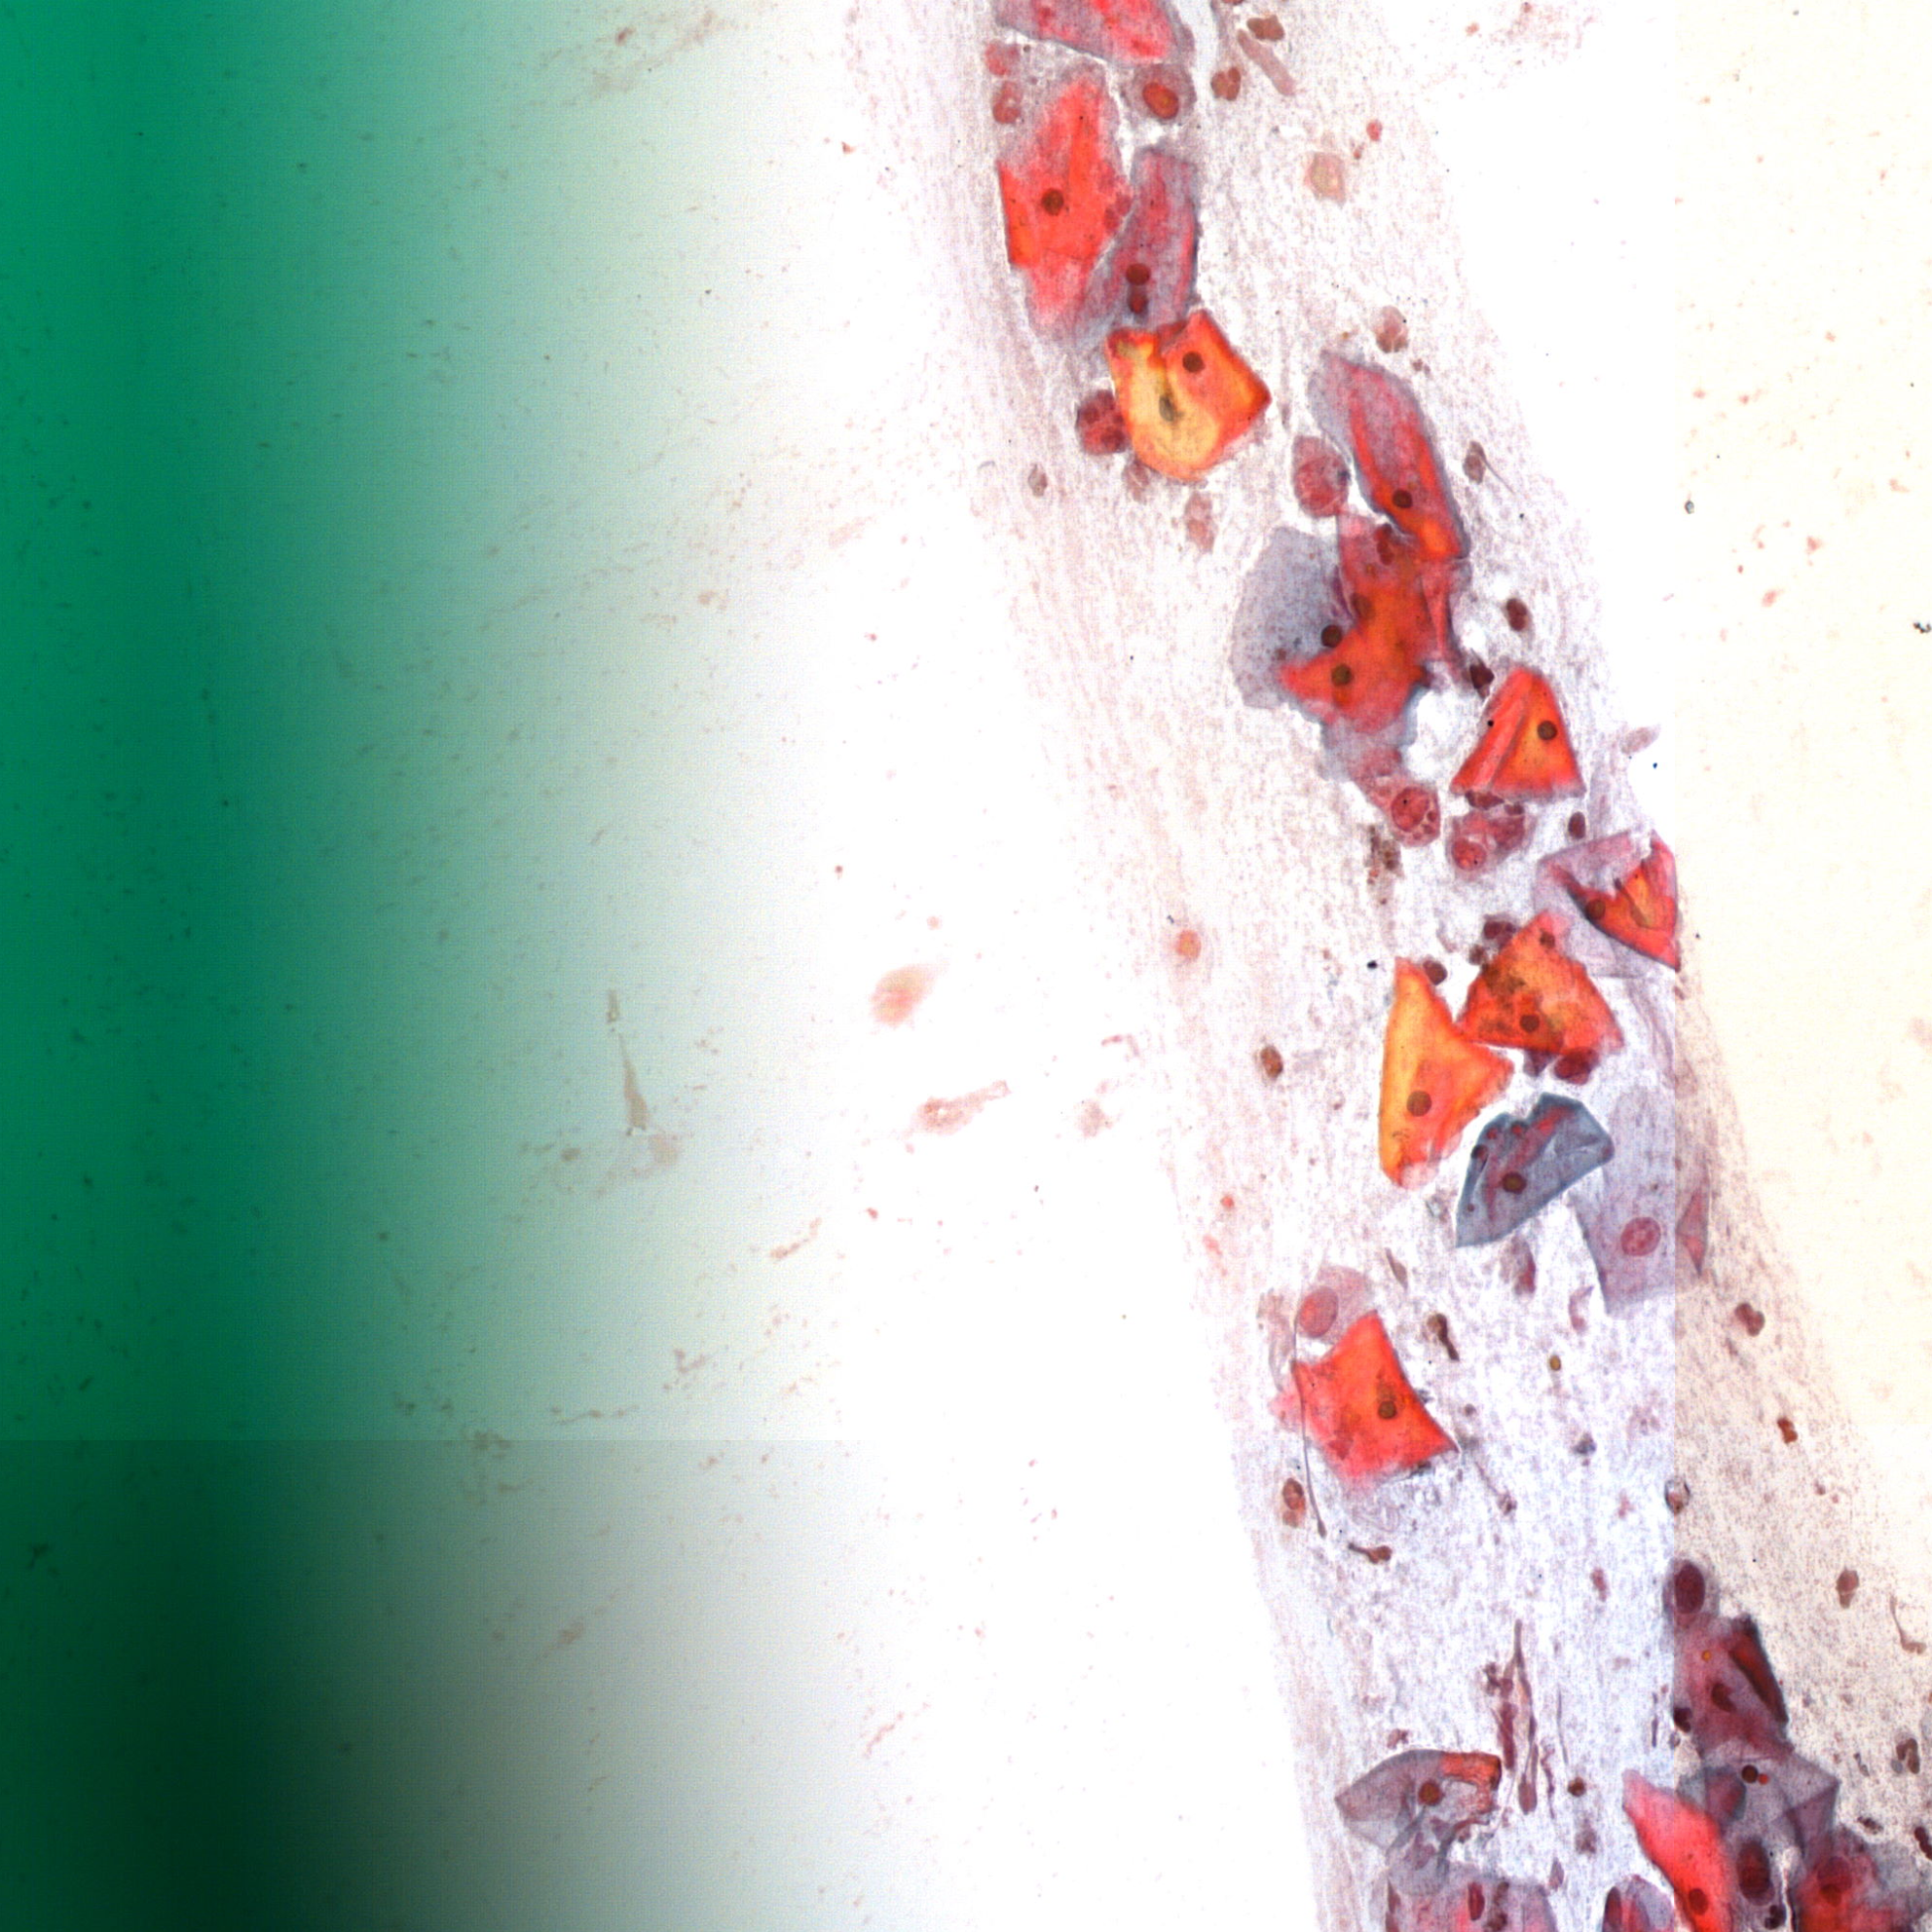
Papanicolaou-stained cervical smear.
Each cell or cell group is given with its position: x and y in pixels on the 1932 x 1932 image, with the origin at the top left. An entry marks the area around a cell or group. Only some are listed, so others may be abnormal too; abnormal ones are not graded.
1. No epithelial abnormality (NILM): x=1125, y=248
2. No epithelial abnormality (NILM): x=1309, y=618
3. No epithelial abnormality (NILM): x=1465, y=1897